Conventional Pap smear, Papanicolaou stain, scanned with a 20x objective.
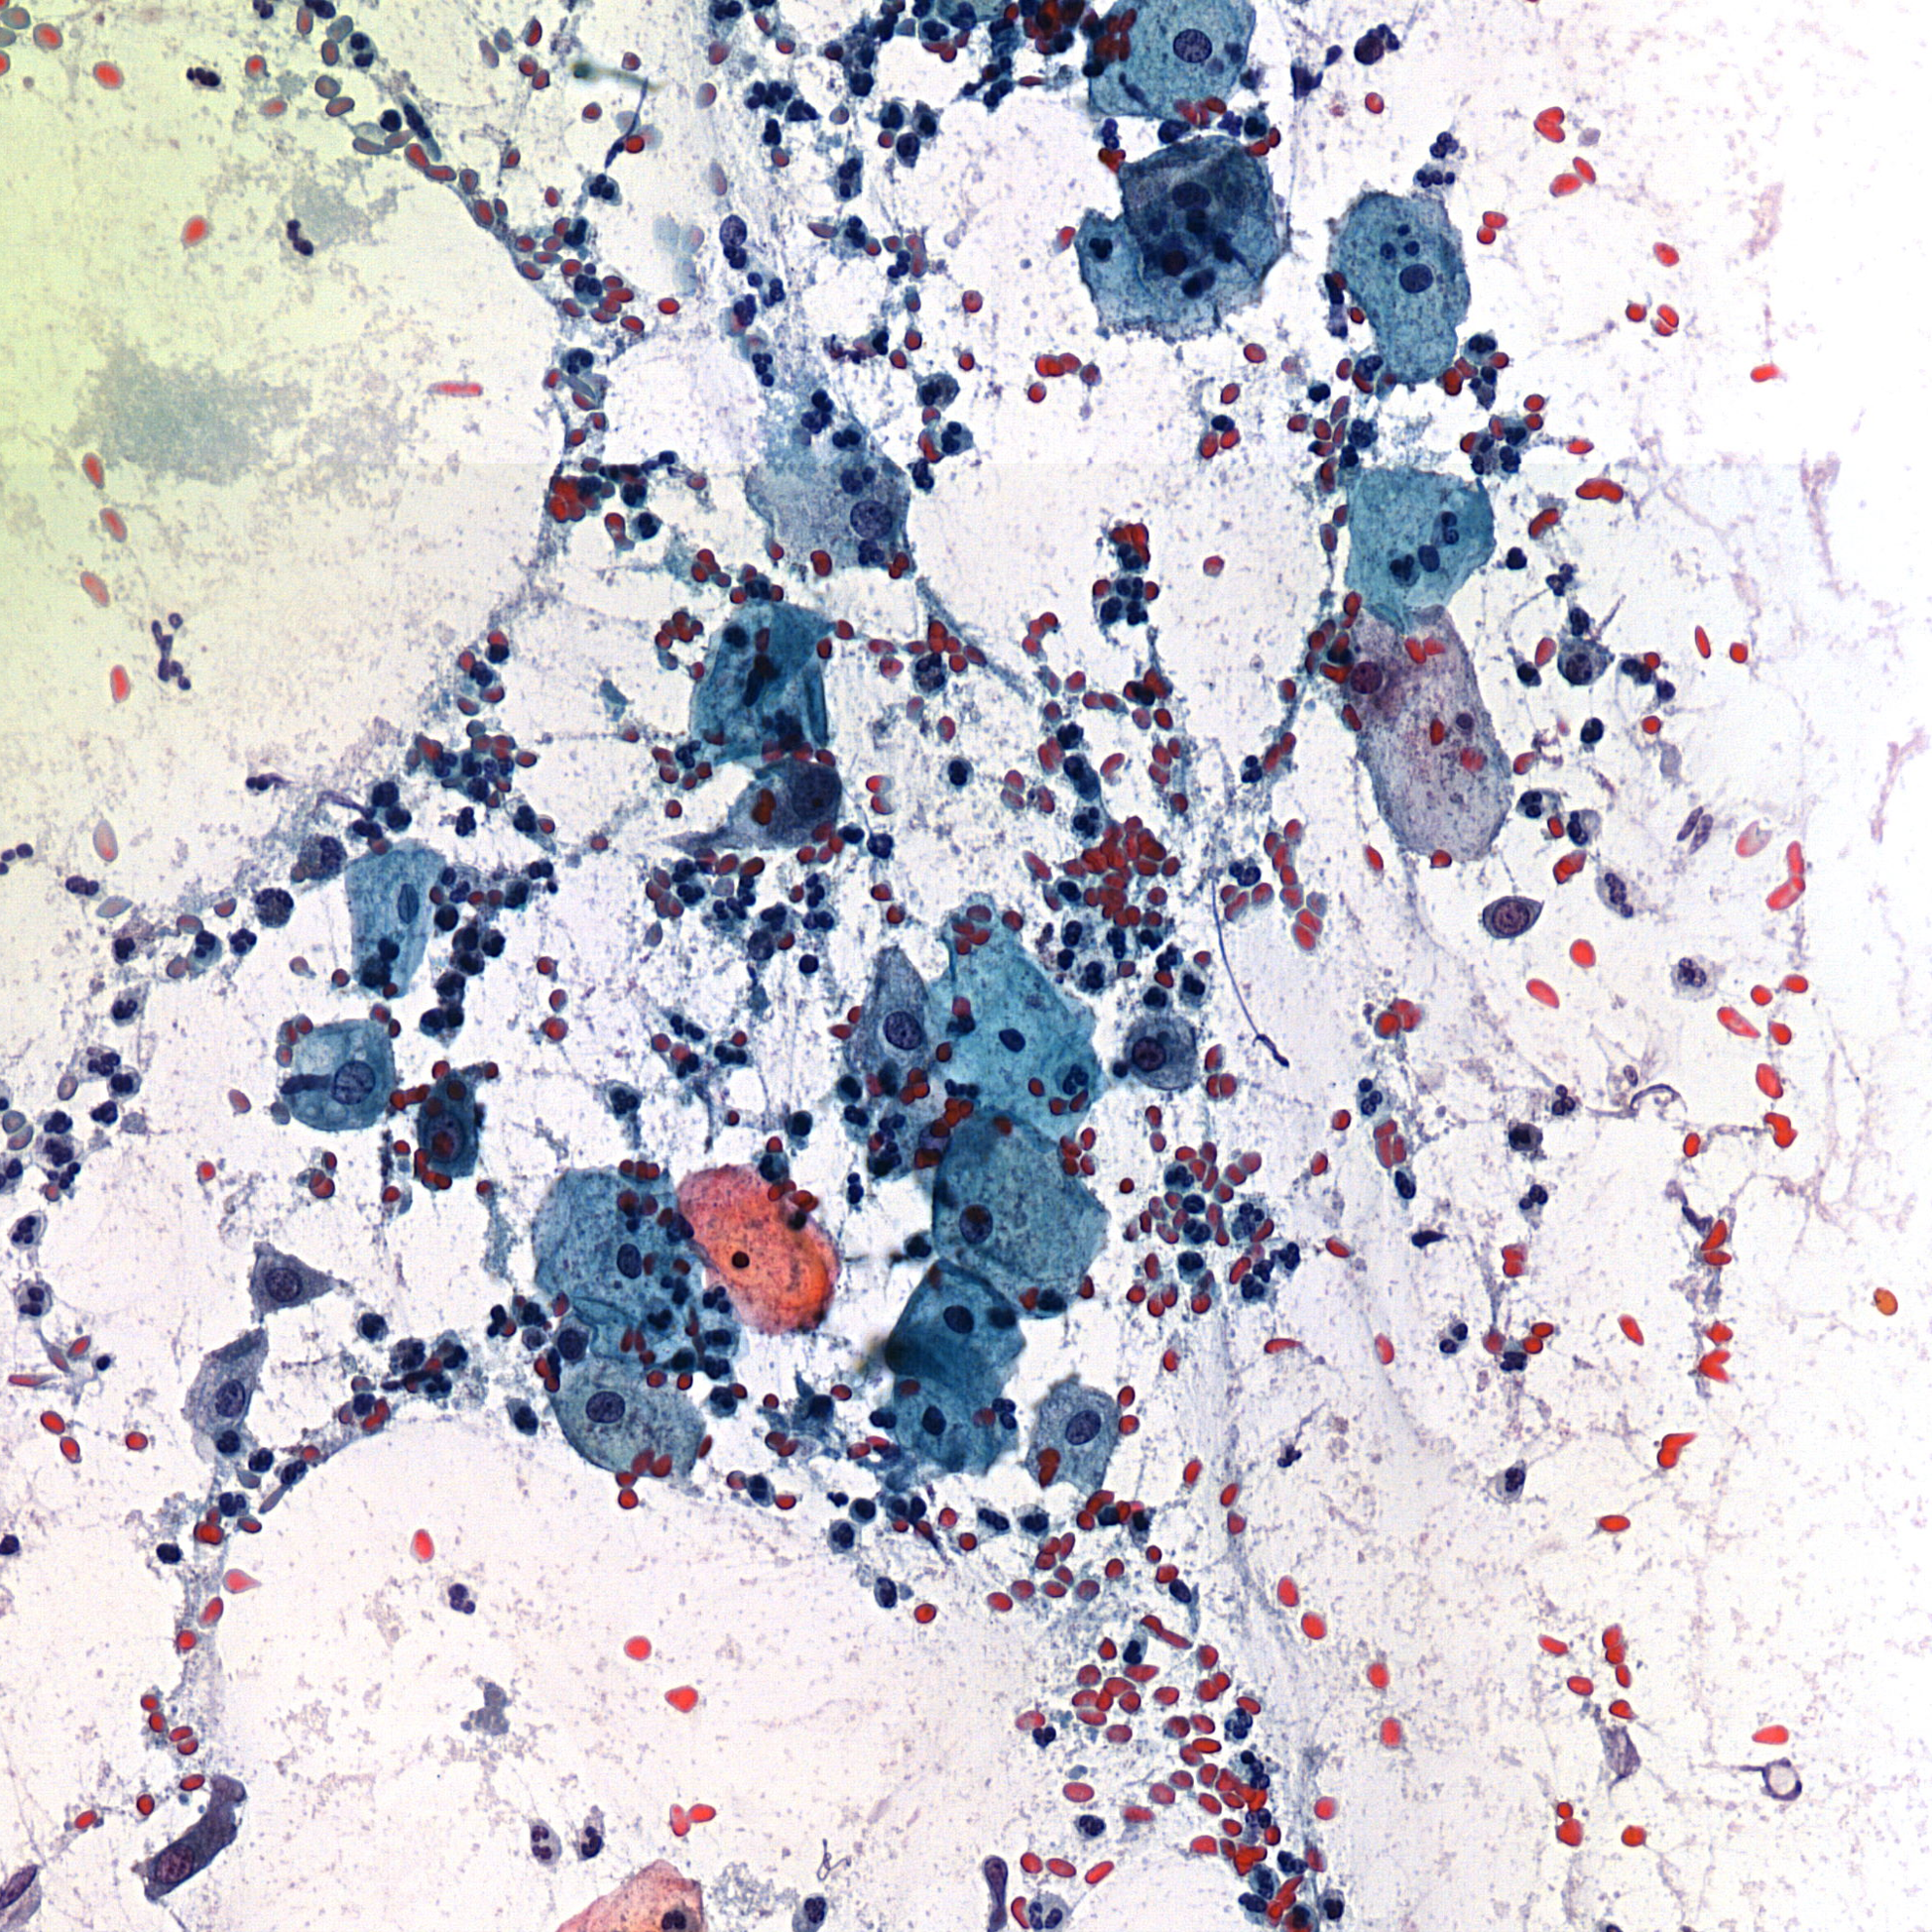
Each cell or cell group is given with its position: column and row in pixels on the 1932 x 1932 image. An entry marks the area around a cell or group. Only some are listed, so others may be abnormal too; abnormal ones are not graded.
Normal, NILM: column 1171, row 55; column 1174, row 247; column 1400, row 288; column 825, row 498; column 1411, row 529; column 763, row 676; column 1431, row 764; column 397, row 914; column 215, row 1421; column 1074, row 1434